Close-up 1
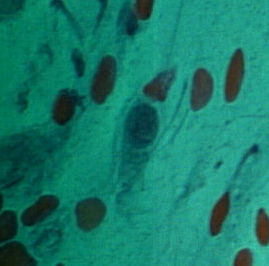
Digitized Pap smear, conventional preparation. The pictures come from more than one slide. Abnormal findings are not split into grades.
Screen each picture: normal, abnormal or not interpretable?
Interpretation: normal, NILM.
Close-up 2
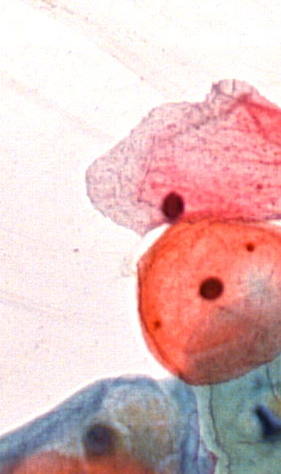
Seen here: normal, NILM.
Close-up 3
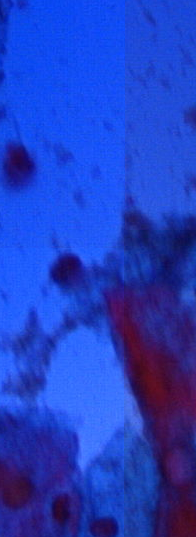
Read as unsuitable for assessment.
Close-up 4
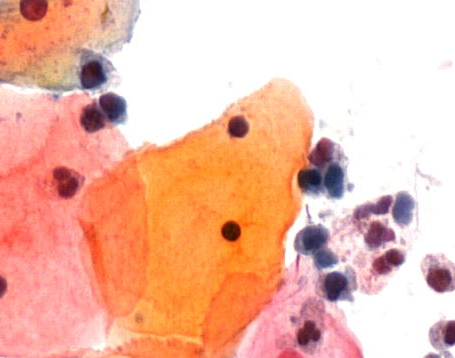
Read as normal, NILM.